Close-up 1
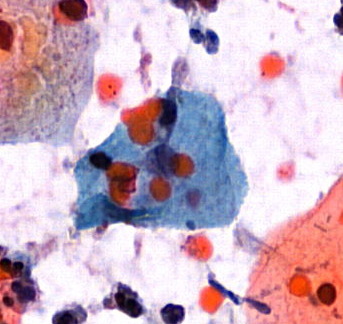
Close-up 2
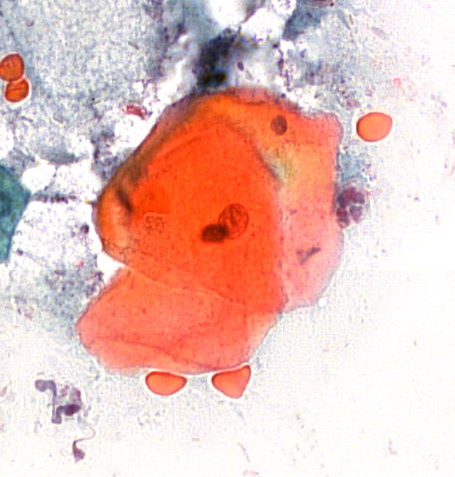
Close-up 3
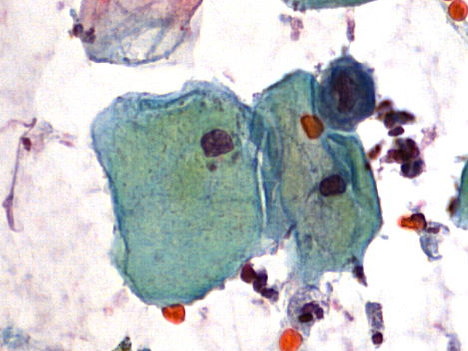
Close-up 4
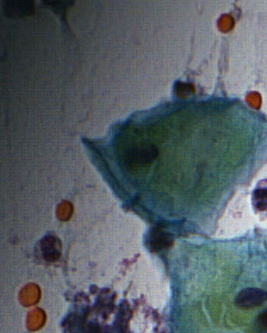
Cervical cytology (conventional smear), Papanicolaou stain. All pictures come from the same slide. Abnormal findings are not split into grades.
Close-up 1: normal, NILM
Close-up 2: normal, NILM
Close-up 3: normal, NILM
Close-up 4: normal, NILM